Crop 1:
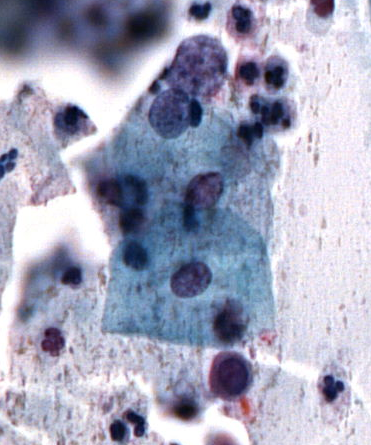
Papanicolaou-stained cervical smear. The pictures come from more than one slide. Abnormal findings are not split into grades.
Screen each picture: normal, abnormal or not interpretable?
Classified as negative for intraepithelial lesion or malignancy (NILM).
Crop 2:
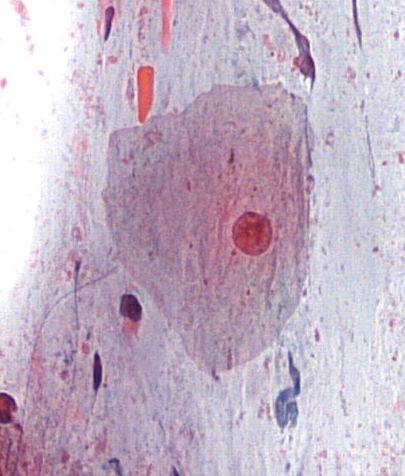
Negative for intraepithelial lesion or malignancy (NILM).
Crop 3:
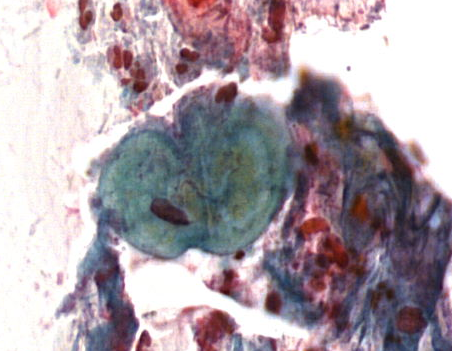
Read as negative for intraepithelial lesion or malignancy (NILM).
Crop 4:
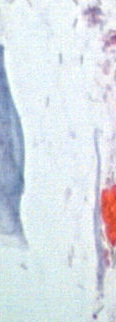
Read as unsuitable for assessment.
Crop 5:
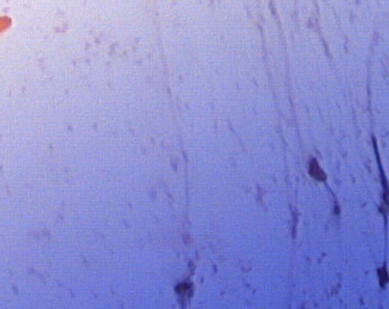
Classified as unsuitable for assessment.